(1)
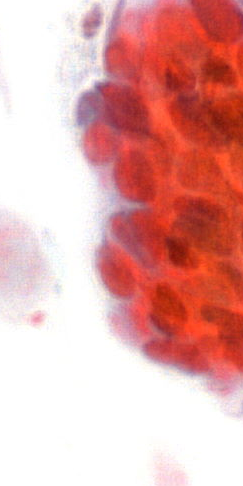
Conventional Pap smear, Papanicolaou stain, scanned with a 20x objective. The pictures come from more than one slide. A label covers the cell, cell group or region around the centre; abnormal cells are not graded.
Screening result: epithelial cell abnormality
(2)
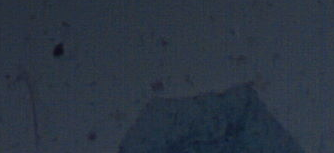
Screening result: unsuitable for assessment
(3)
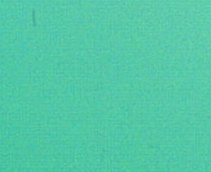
Screening result: unsuitable for assessment
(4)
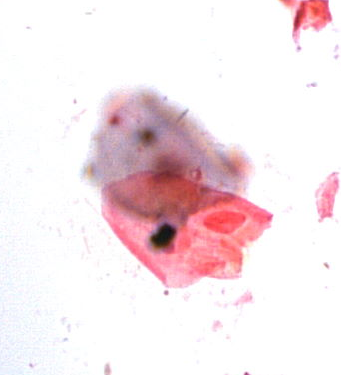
Screening result: normal cells (NILM)
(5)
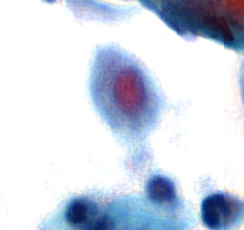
Screening result: normal cells (NILM)
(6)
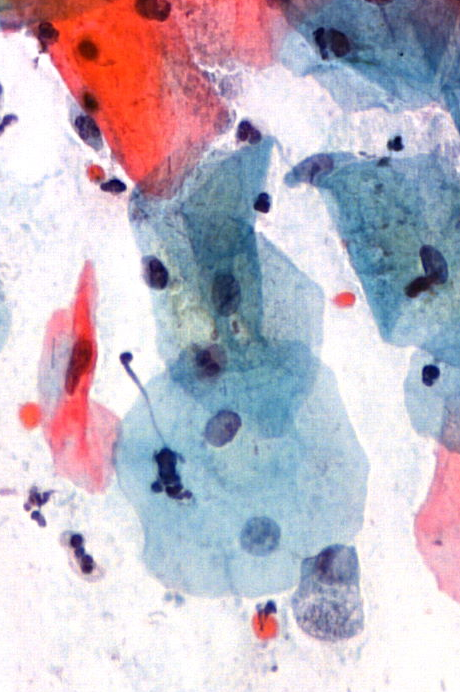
Screening result: normal cells (NILM)
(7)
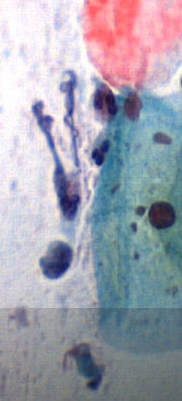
Screening result: normal cells (NILM)
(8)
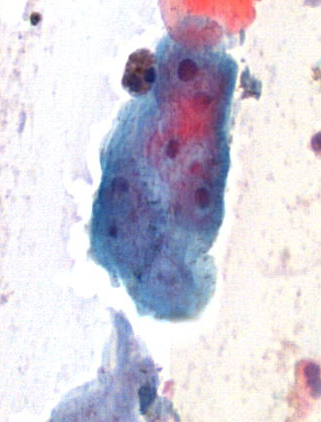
Screening result: normal cells (NILM)